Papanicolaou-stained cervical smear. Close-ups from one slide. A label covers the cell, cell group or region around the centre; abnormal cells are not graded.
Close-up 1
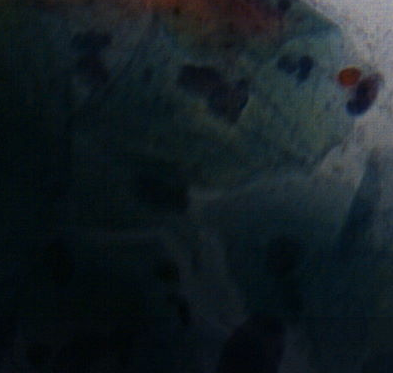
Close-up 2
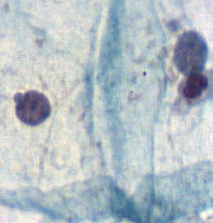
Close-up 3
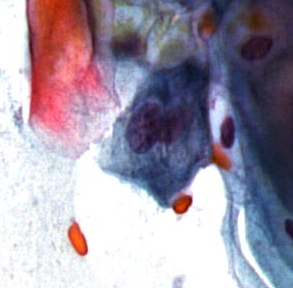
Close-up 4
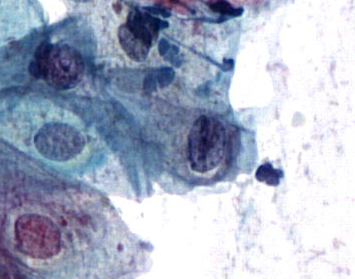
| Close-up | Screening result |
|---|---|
| 1 | abnormal epithelial cells |
| 2 | normal, NILM |
| 3 | abnormal epithelial cells |
| 4 | abnormal epithelial cells |